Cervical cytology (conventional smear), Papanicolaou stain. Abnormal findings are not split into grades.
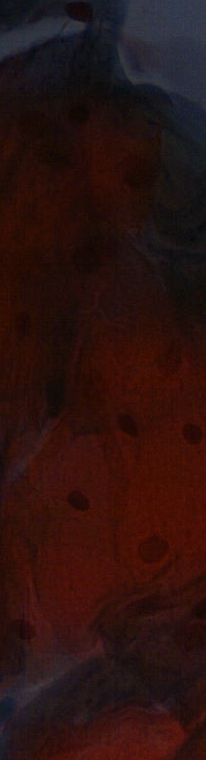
Screening result: not interpretable